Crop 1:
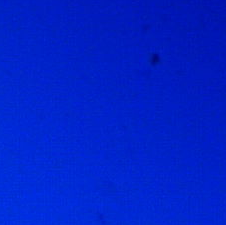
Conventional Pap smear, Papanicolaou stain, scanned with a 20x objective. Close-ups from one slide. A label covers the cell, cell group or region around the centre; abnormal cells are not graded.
Unsuitable for assessment.
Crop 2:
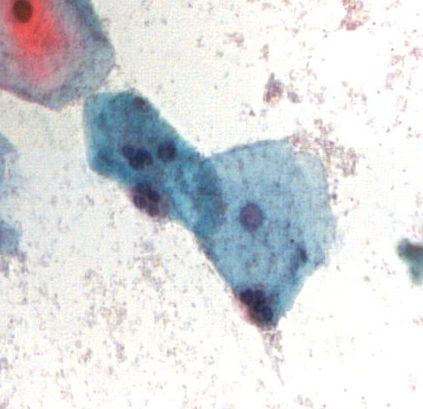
Read as no epithelial abnormality (NILM).
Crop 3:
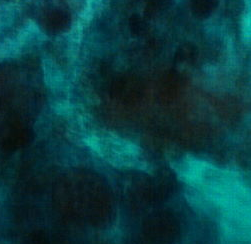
Unsuitable for assessment.
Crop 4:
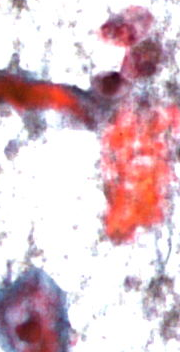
Interpretation: unsuitable for assessment.
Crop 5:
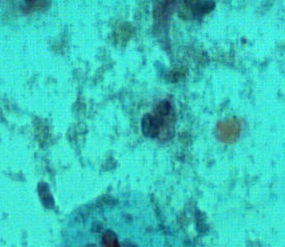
Interpretation: unsuitable for assessment.
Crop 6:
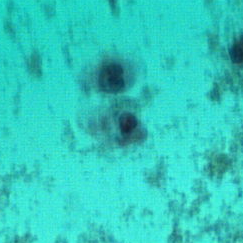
Seen here: unsuitable for assessment.